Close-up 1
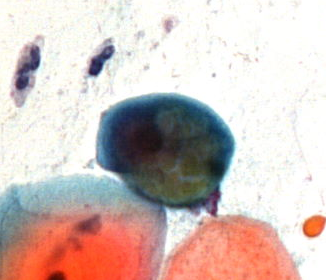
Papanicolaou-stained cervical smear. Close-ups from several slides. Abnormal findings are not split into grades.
Read as unsuitable for assessment.
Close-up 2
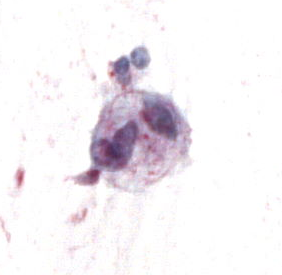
Seen here: abnormal cells (epithelial cell abnormality).
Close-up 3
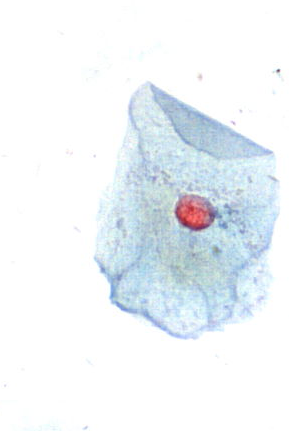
Interpretation: normal cells (NILM).
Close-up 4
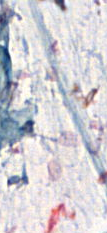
Interpretation: unsuitable for assessment.
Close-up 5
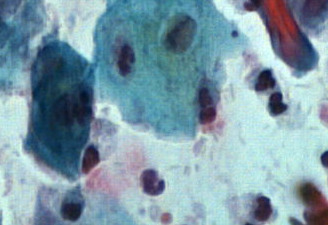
Read as normal cells (NILM).